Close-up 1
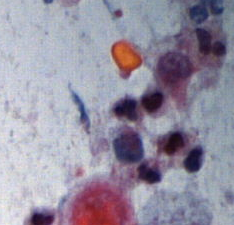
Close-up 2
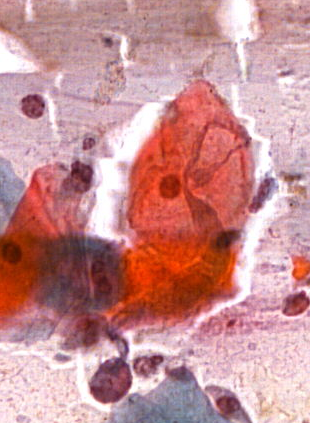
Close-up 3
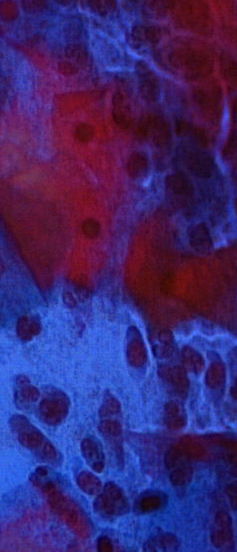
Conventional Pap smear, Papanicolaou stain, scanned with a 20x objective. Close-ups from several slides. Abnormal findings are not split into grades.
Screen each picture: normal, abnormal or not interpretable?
Close-up 1: unsuitable for assessment
Close-up 2: no epithelial abnormality (NILM)
Close-up 3: unsuitable for assessment